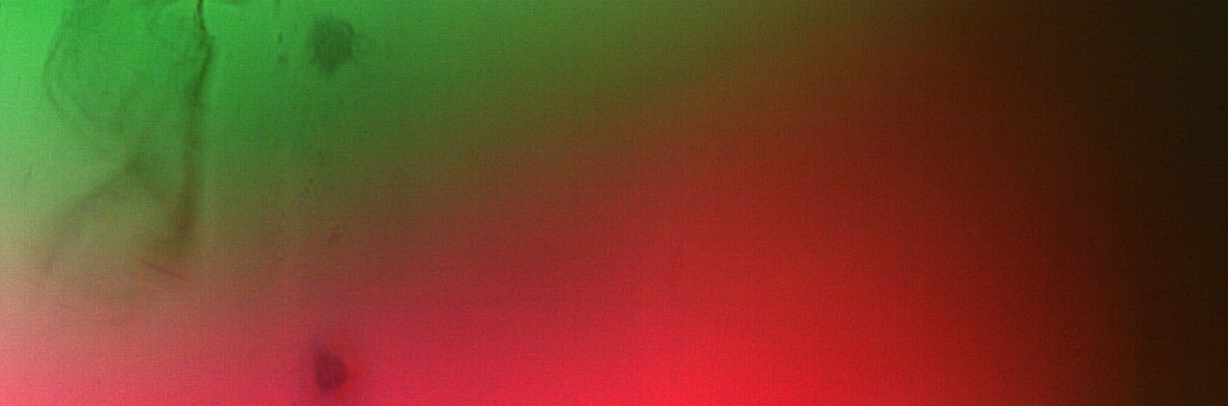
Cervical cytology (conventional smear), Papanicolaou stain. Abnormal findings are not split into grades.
Not suitable for evaluation.